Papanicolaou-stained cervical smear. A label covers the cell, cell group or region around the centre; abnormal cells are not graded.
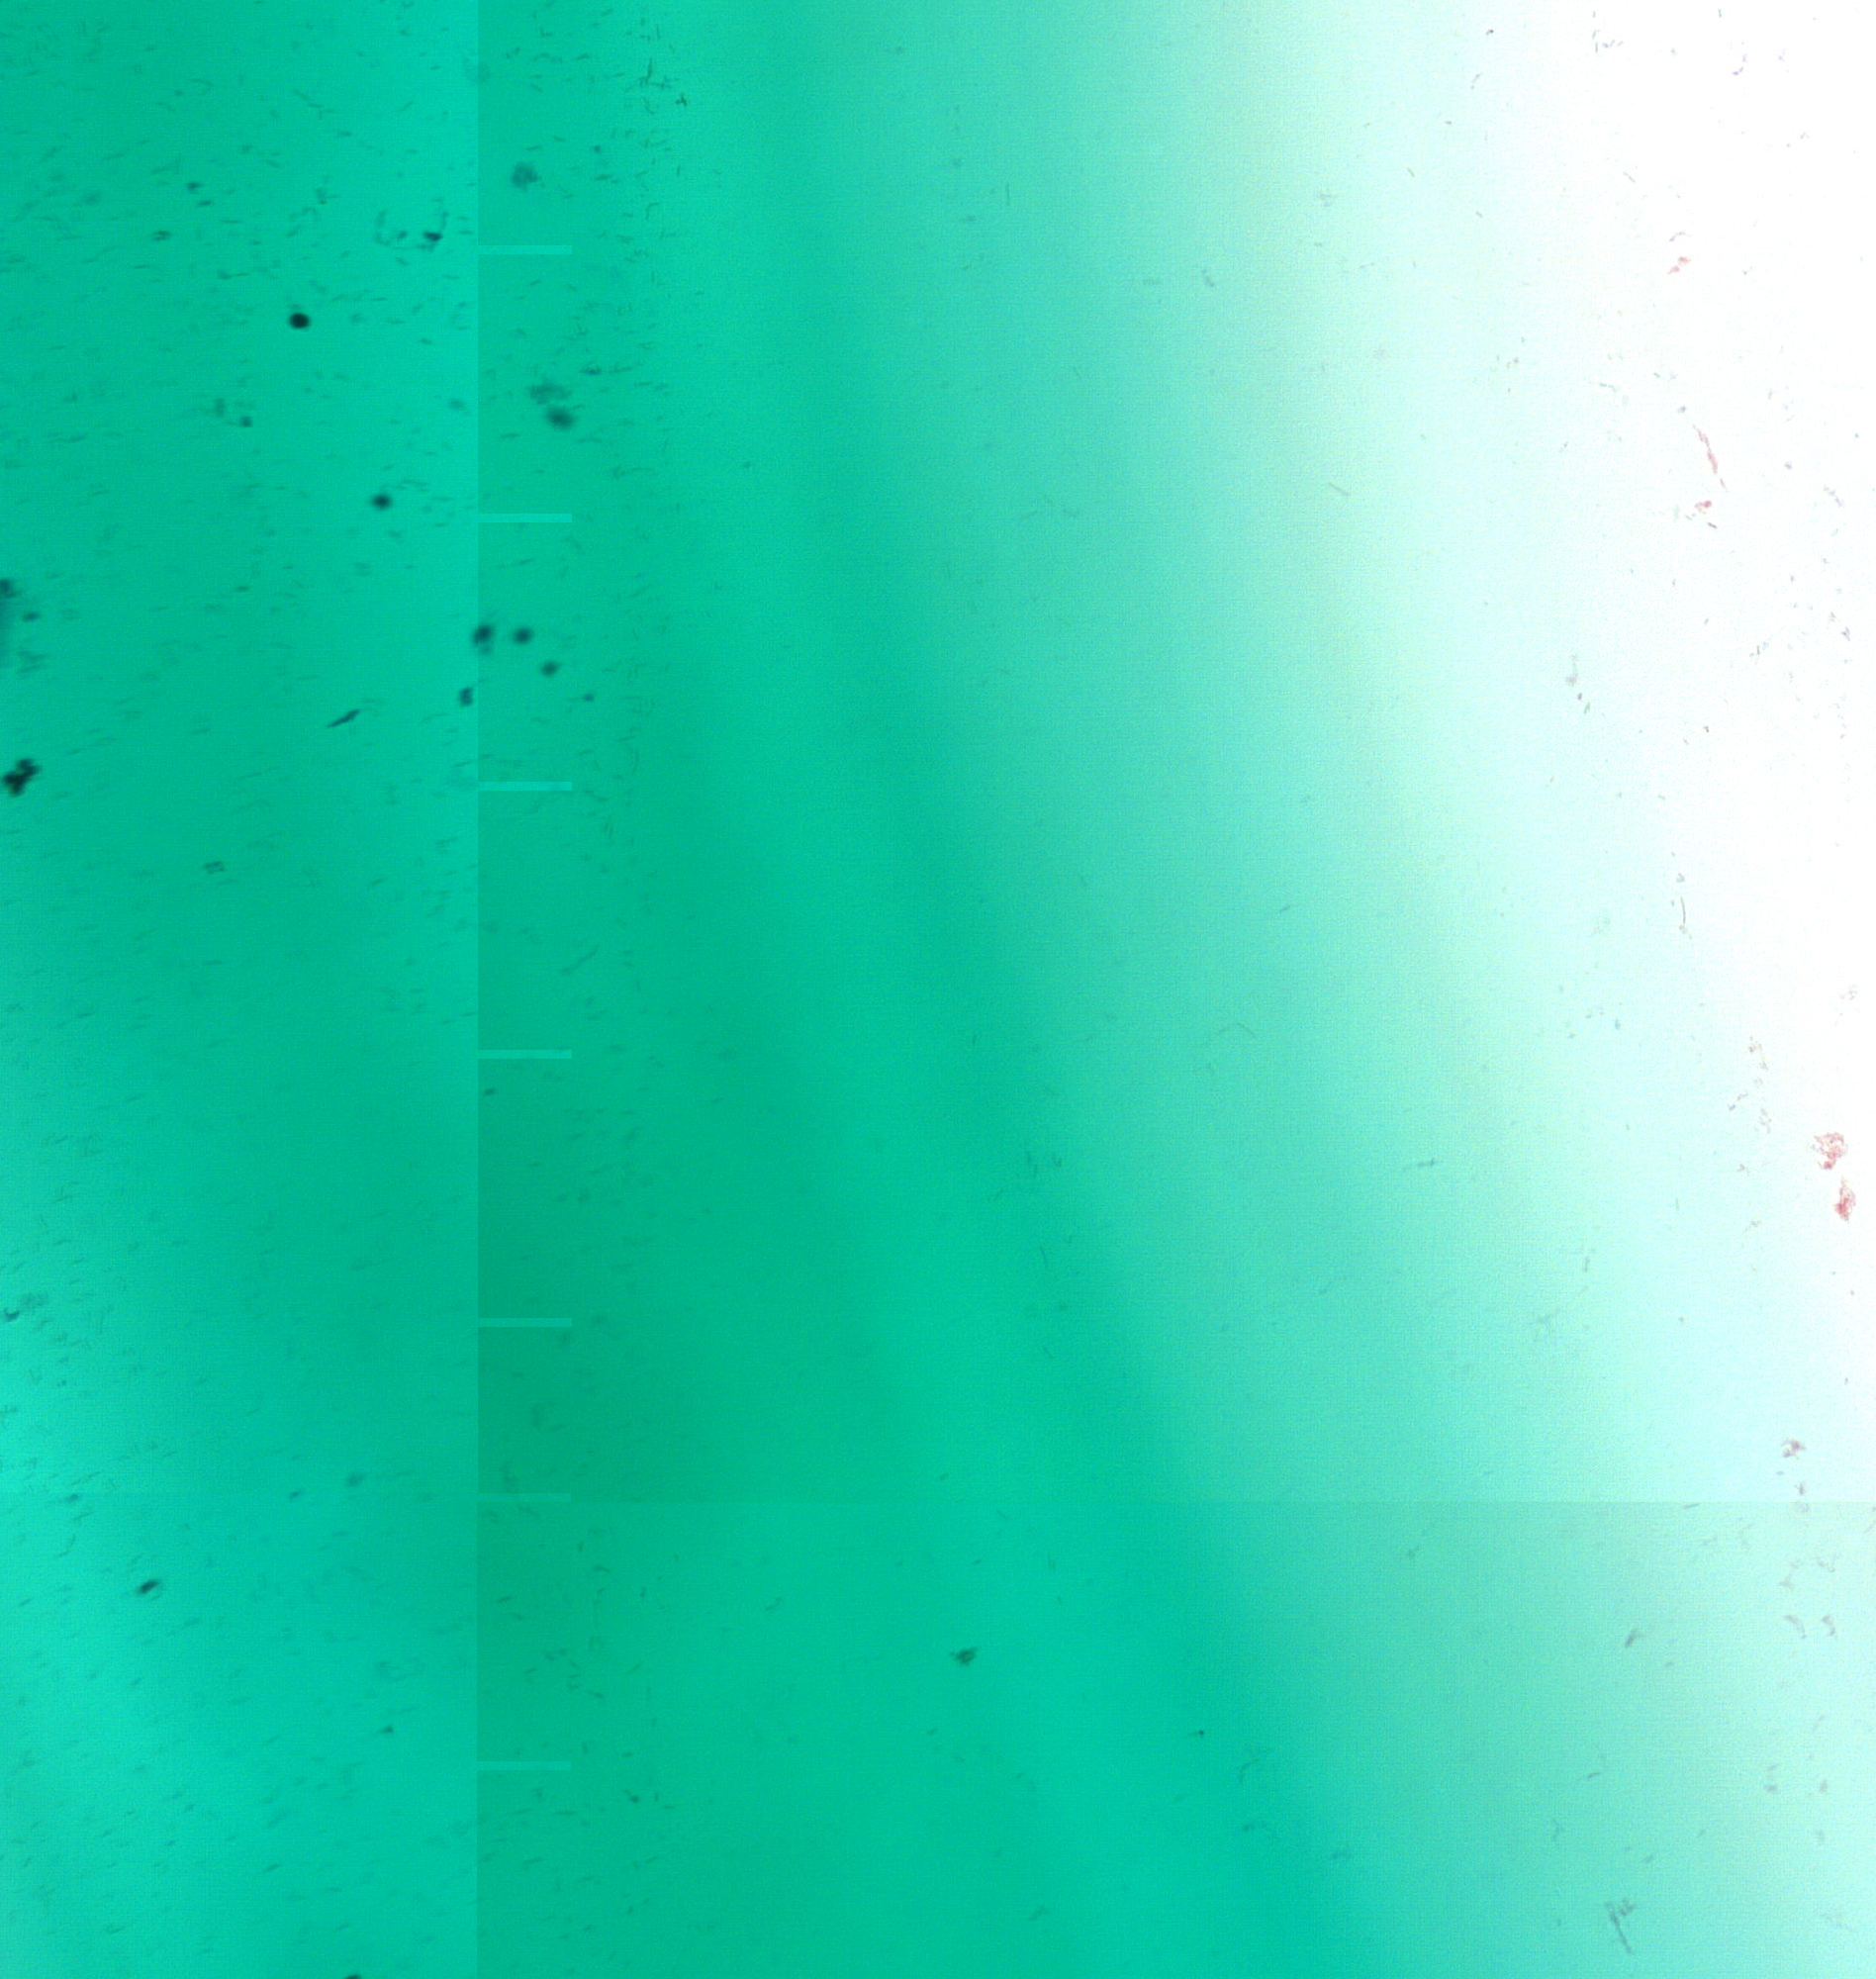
Seen here: not suitable for evaluation.